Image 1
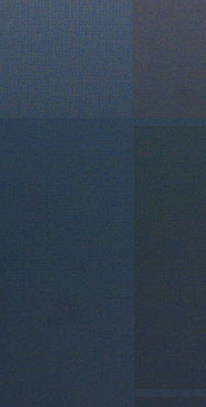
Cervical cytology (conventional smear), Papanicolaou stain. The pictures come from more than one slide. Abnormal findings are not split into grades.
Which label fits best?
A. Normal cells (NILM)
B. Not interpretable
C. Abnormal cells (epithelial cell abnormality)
B. Not interpretable
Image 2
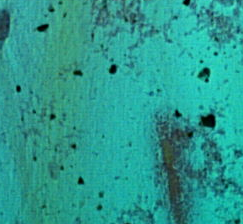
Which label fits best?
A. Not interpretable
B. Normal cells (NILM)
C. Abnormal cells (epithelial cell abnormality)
A. Not interpretable
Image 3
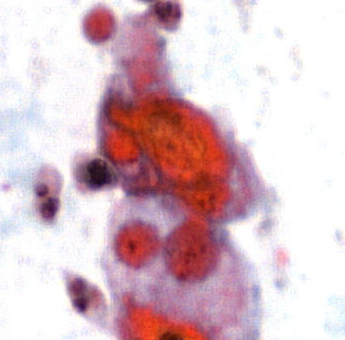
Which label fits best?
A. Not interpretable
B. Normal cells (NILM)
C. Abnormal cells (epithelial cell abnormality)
A. Not interpretable